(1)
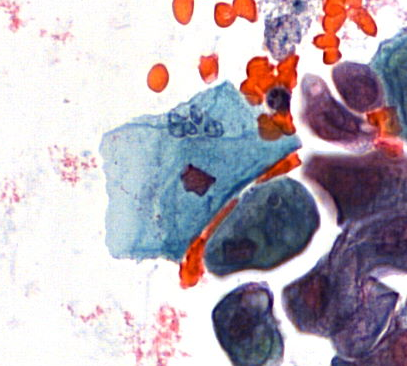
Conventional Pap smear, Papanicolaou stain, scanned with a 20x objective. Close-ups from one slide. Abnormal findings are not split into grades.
Read as normal cells (NILM).
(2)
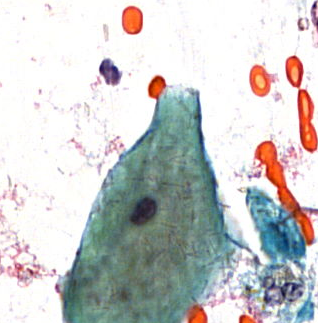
Read as normal cells (NILM).
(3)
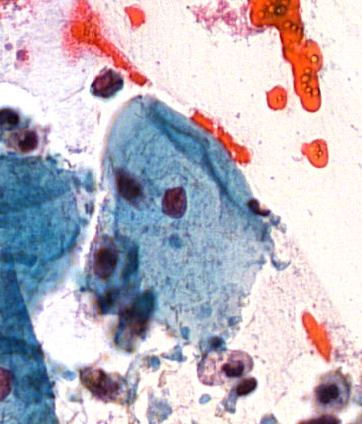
Seen here: normal cells (NILM).
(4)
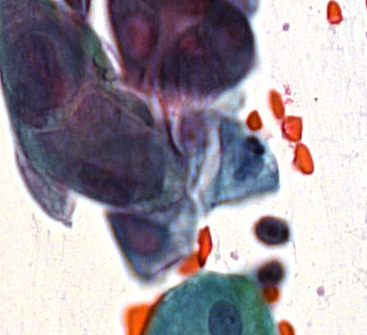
Read as abnormal cells (epithelial cell abnormality).